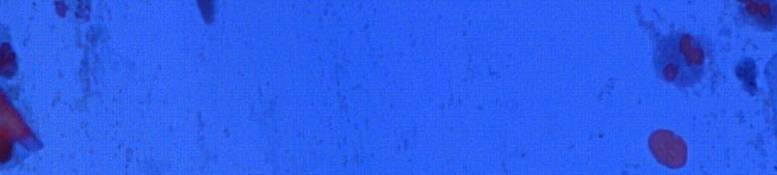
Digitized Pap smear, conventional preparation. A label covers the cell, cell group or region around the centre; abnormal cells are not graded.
Classified as not suitable for evaluation.